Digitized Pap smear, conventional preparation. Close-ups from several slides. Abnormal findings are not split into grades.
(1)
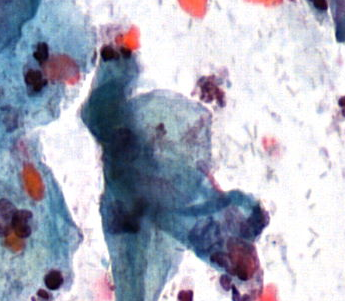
Screening result: normal cells (NILM)
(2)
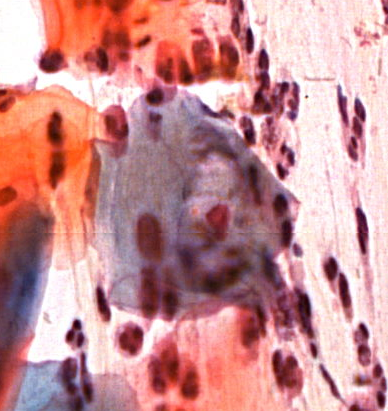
Screening result: normal cells (NILM)
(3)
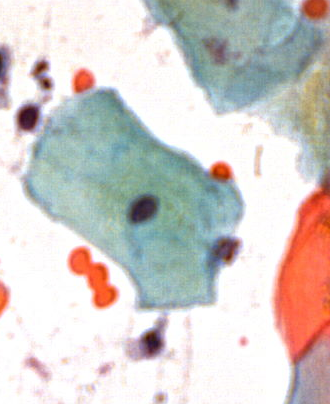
Screening result: normal cells (NILM)
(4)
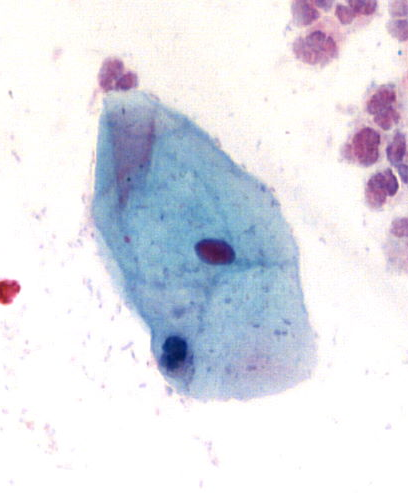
Screening result: normal cells (NILM)